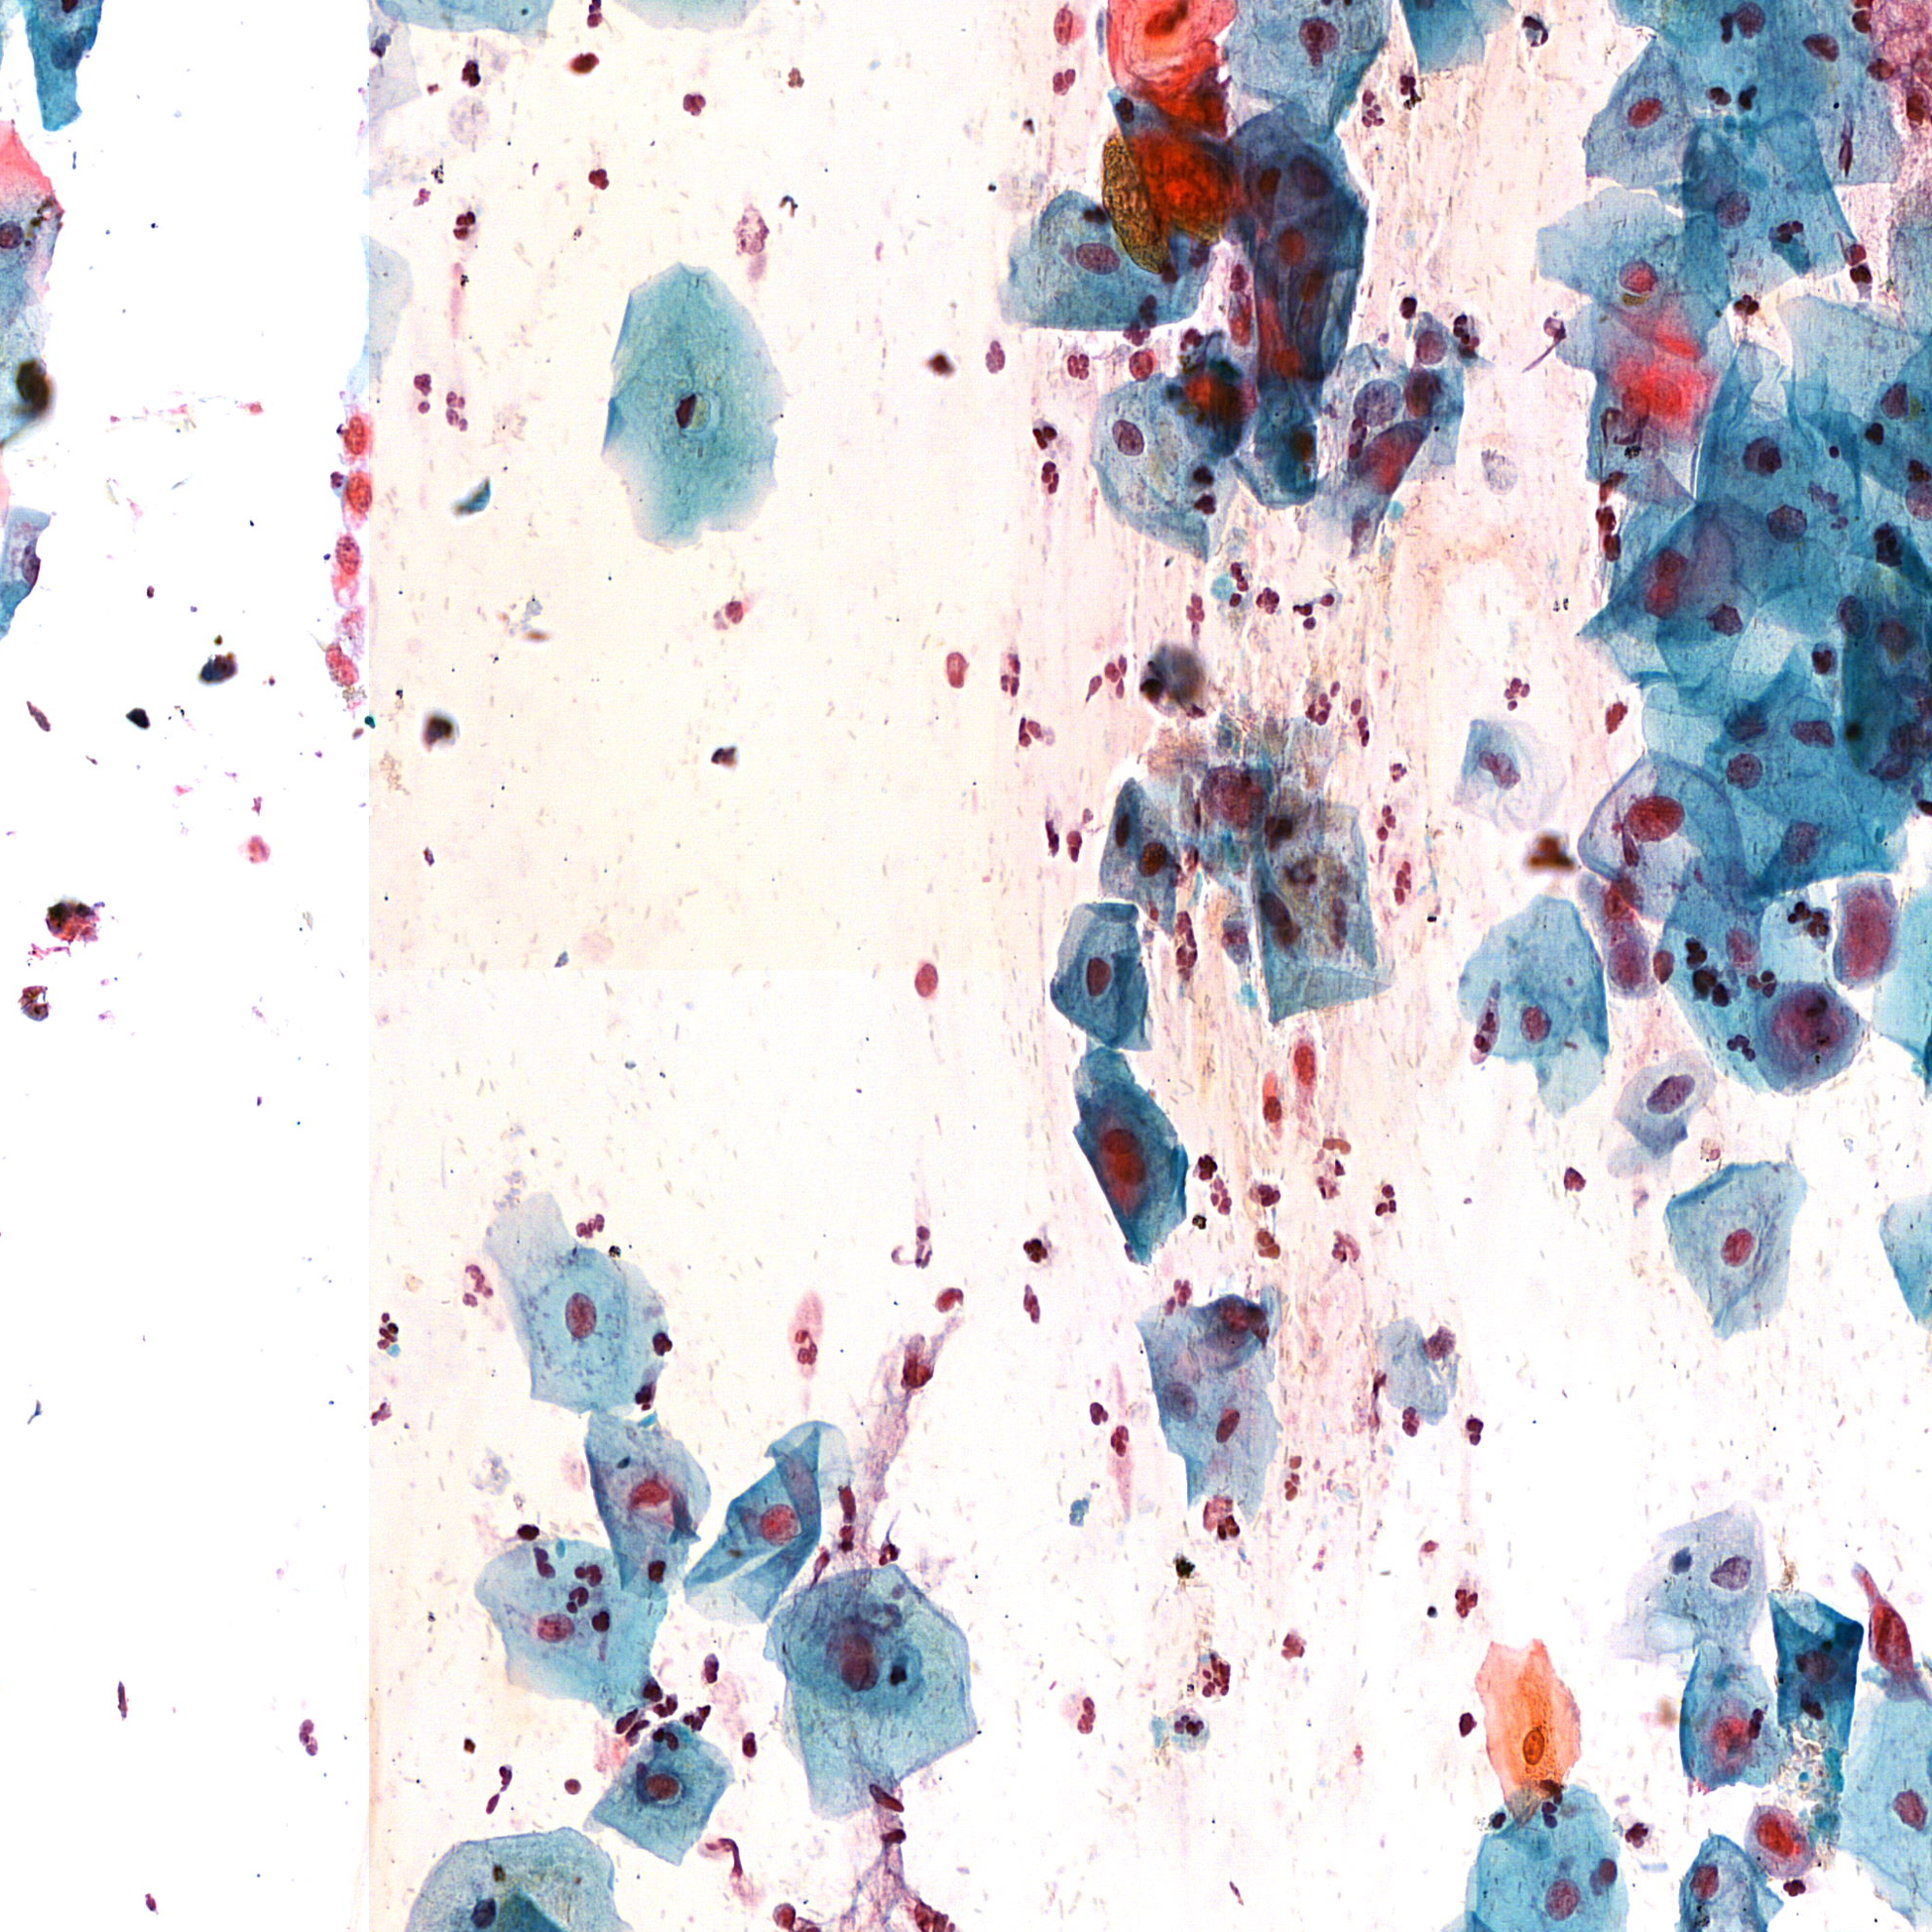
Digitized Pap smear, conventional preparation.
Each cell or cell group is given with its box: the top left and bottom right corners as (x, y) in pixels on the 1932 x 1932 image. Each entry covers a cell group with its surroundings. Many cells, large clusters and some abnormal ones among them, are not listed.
Normal, NILM at (516, 174), (859, 623)
Abnormal epithelial cells at (1139, 331), (1414, 591)
Abnormal epithelial cells at (1722, 801), (1932, 1176)
Normal, NILM at (330, 1735), (689, 1932)